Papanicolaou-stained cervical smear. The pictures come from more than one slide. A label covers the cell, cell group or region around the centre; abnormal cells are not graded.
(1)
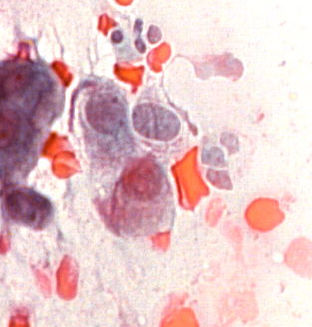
Abnormal epithelial cells.
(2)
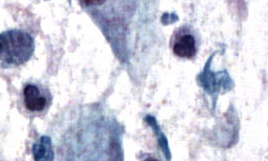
Not interpretable.
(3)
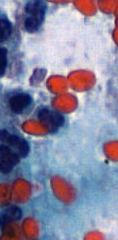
Not interpretable.
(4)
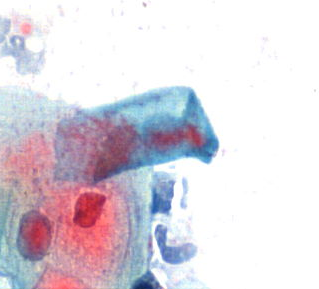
Negative for intraepithelial lesion or malignancy (NILM).
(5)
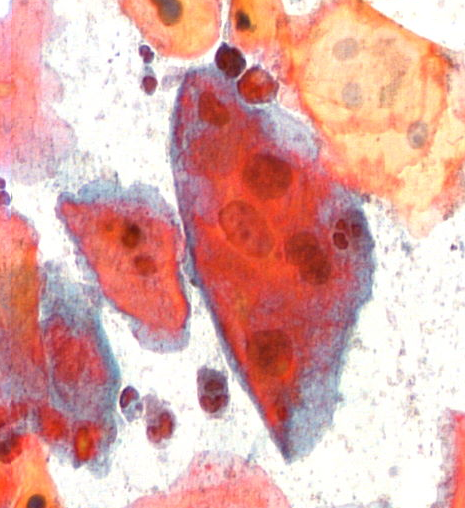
Abnormal epithelial cells.
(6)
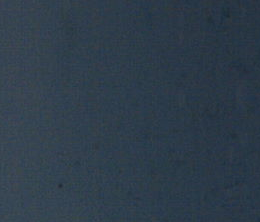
Seen here: not interpretable.
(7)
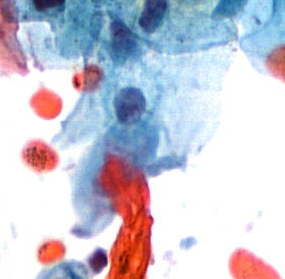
Negative for intraepithelial lesion or malignancy (NILM).
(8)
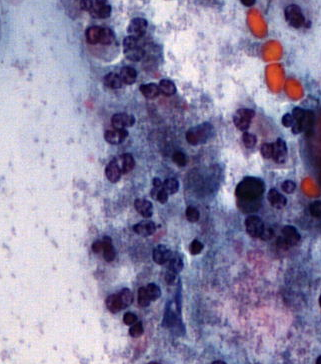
Seen here: not interpretable.